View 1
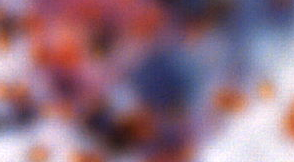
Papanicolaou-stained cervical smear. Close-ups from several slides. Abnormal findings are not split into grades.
Screening result: not interpretable
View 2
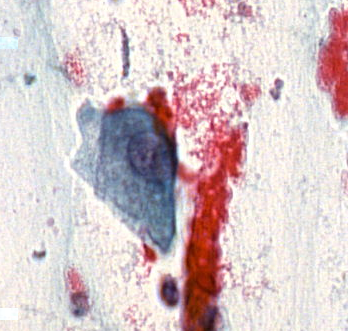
Screening result: no epithelial abnormality (NILM)
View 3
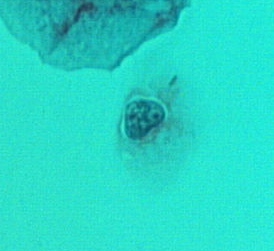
Screening result: not interpretable
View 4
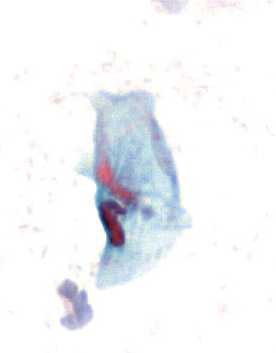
Screening result: no epithelial abnormality (NILM)
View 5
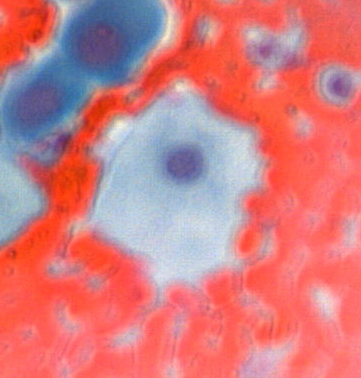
Screening result: not interpretable